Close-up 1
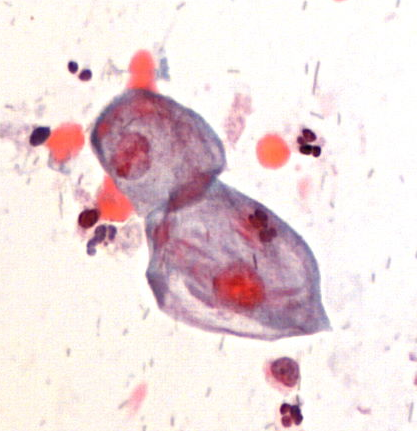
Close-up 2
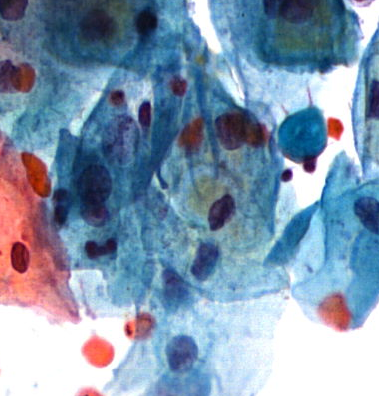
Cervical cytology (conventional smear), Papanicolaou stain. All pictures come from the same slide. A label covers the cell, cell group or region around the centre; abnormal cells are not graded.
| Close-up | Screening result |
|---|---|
| 1 | epithelial cell abnormality |
| 2 | epithelial cell abnormality |